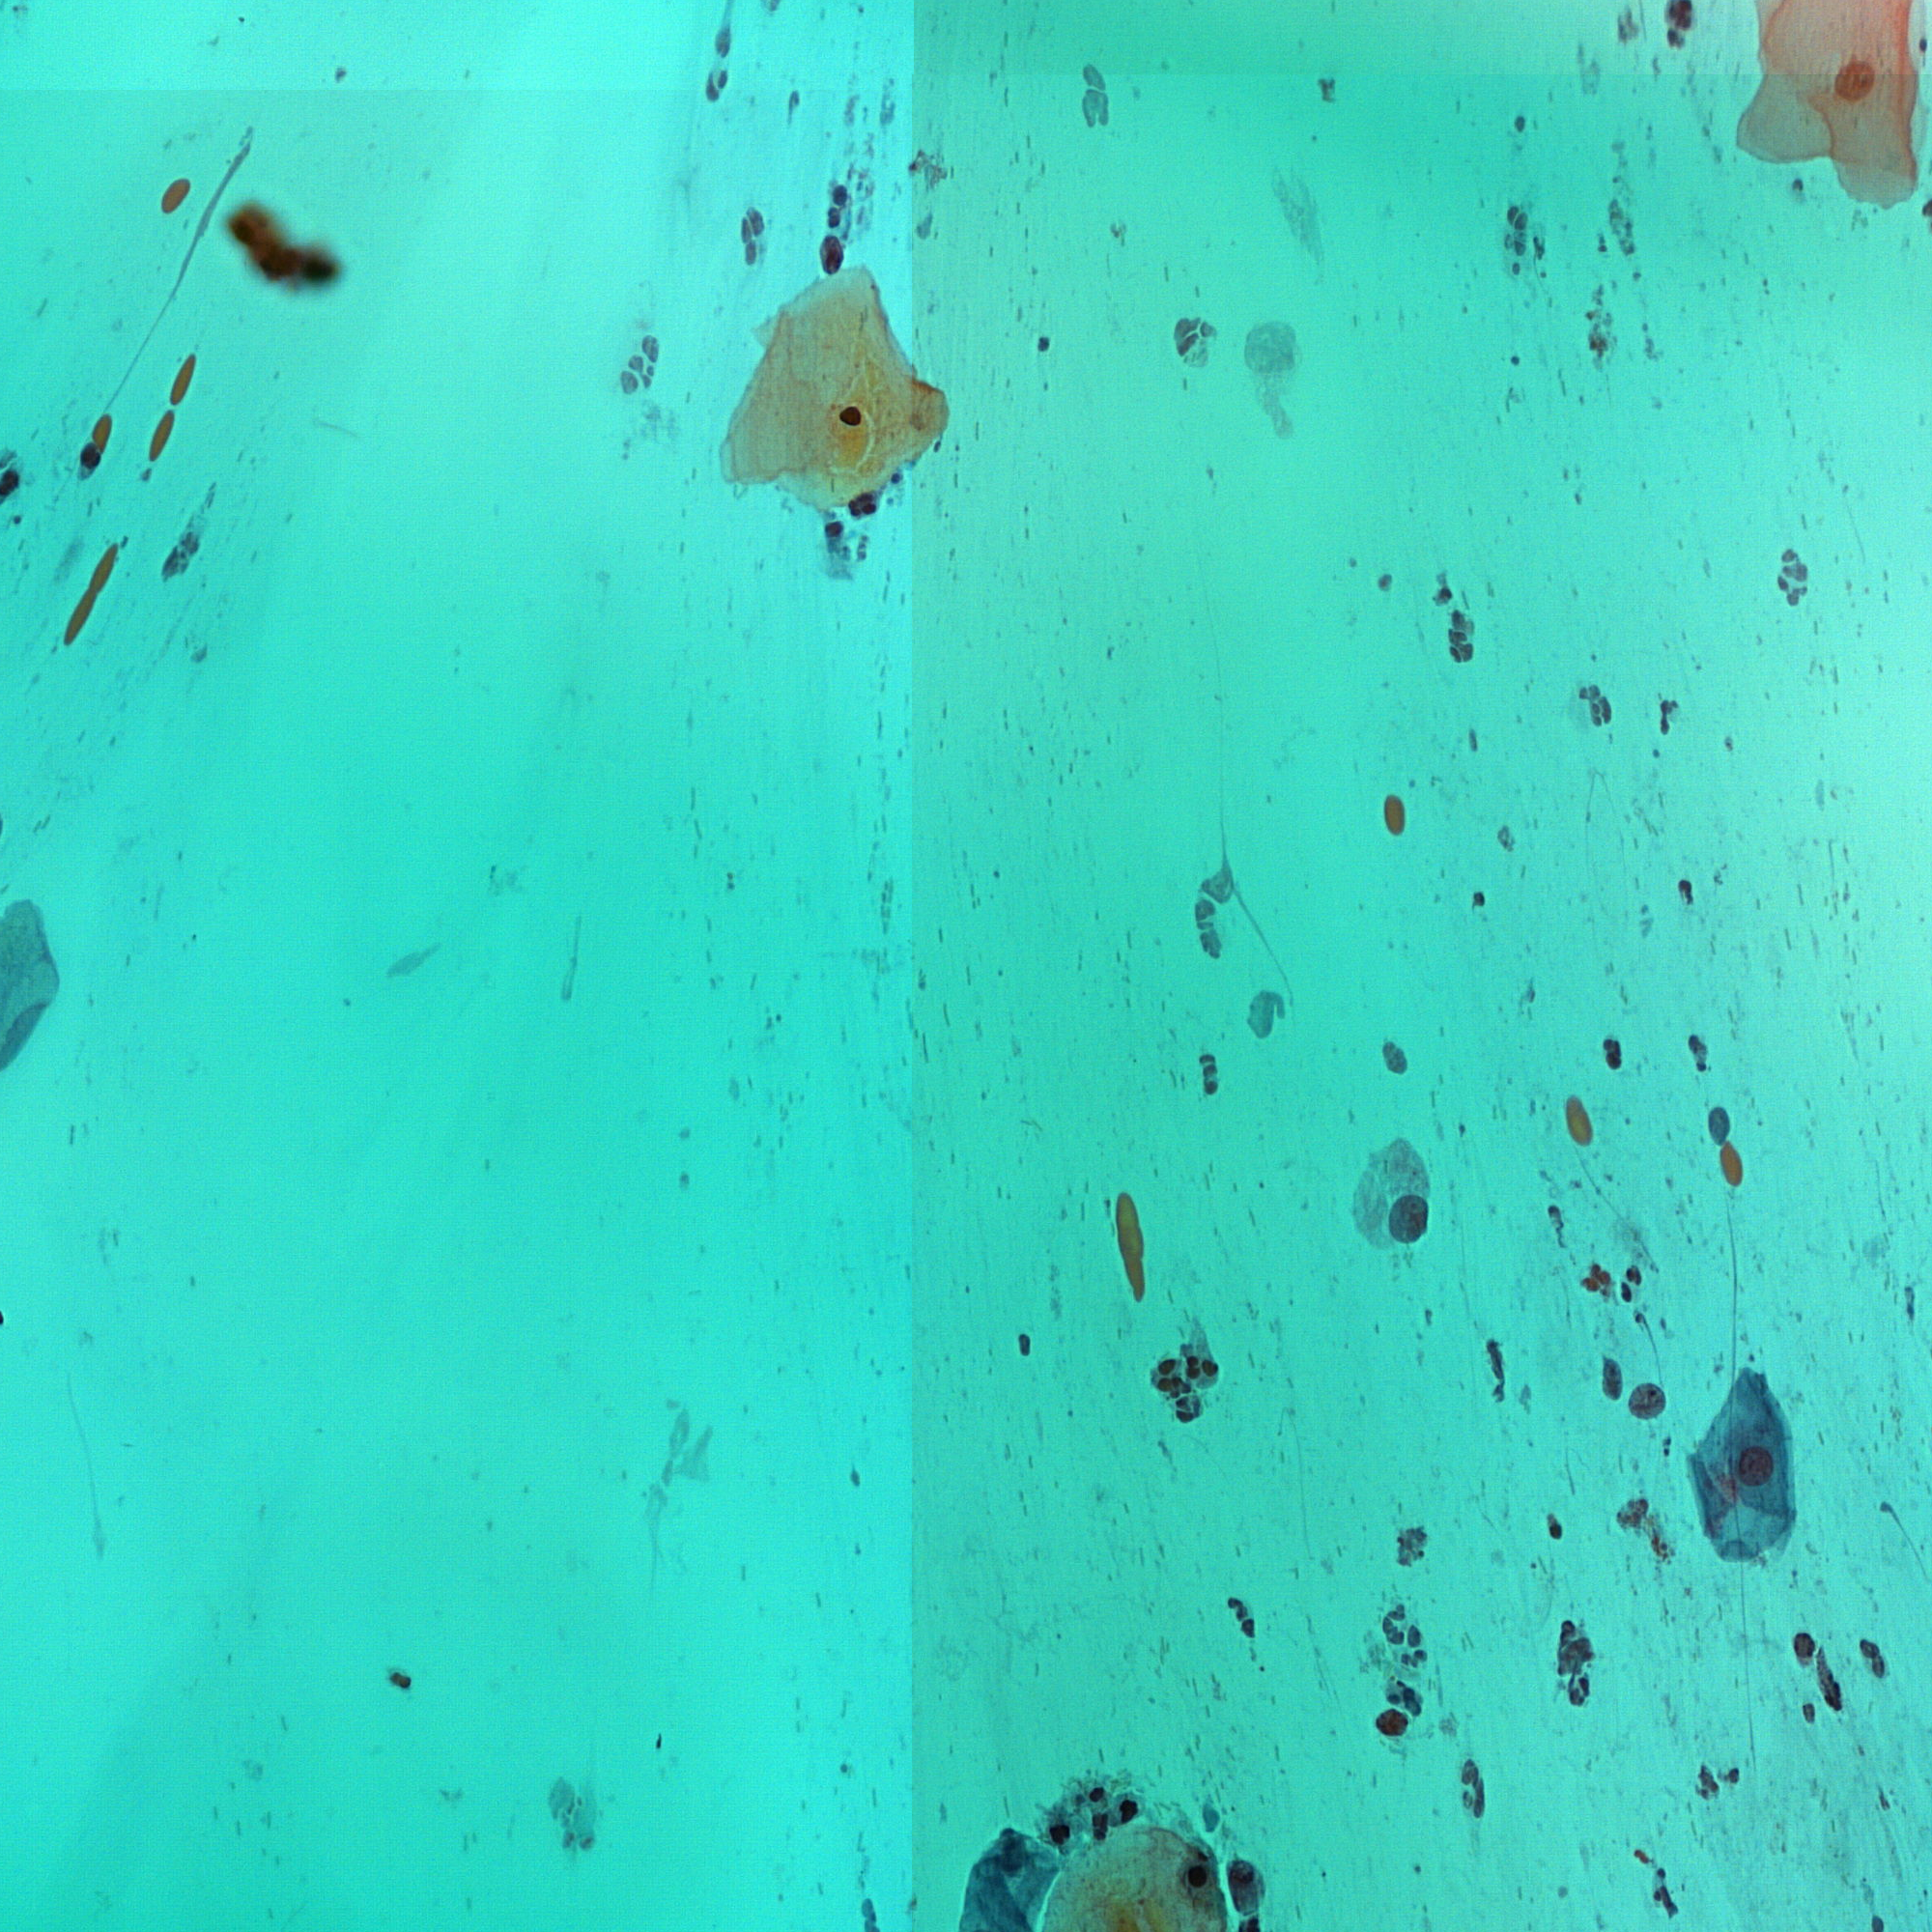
Papanicolaou-stained cervical smear.
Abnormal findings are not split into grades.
{"screening_result": "not interpretable"}